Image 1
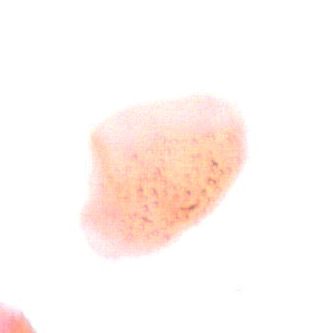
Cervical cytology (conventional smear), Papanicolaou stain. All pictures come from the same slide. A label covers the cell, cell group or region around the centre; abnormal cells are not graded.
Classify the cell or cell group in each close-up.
Not suitable for evaluation.
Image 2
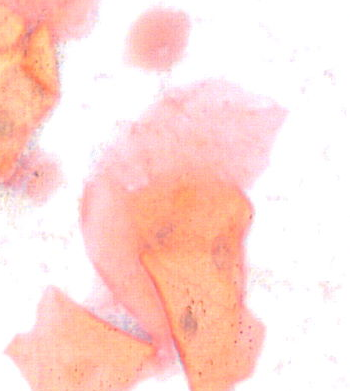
Not suitable for evaluation.
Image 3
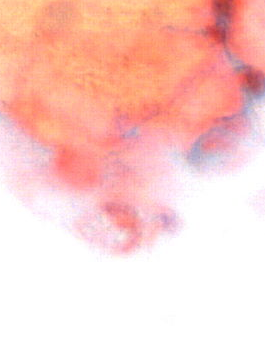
Interpretation: not suitable for evaluation.
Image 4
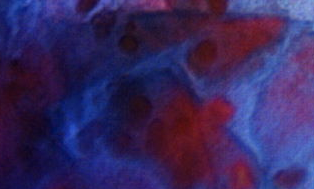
Seen here: not suitable for evaluation.